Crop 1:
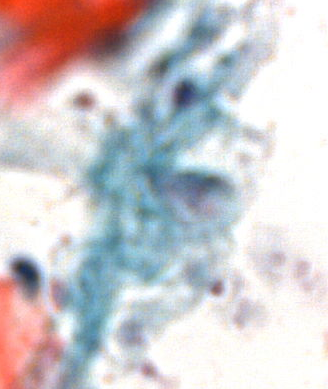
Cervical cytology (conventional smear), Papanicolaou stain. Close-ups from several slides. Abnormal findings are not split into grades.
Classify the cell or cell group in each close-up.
Seen here: epithelial cell abnormality.
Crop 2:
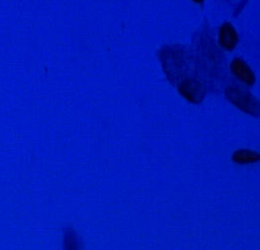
Interpretation: not suitable for evaluation.
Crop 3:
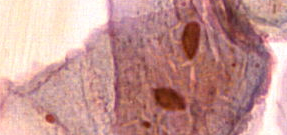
Read as normal, NILM.
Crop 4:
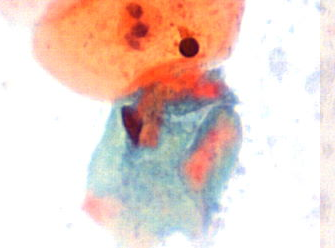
Read as normal, NILM.
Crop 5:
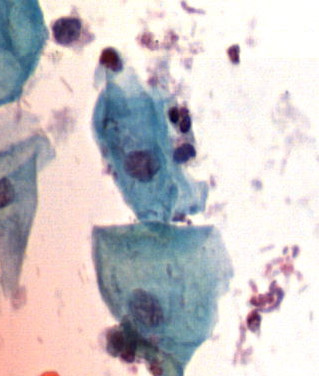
Classified as normal, NILM.
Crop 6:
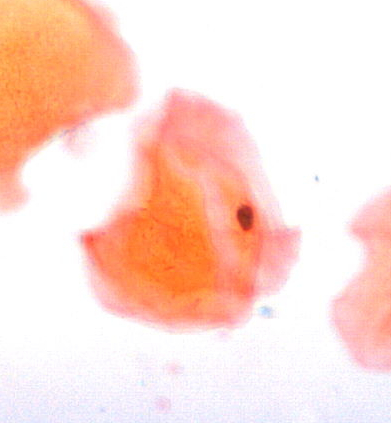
Classified as normal, NILM.